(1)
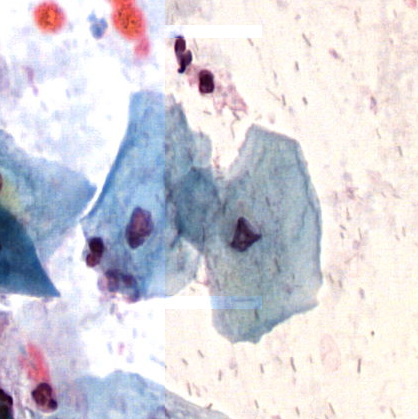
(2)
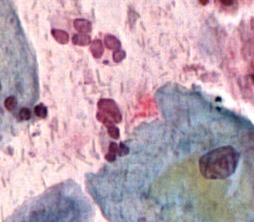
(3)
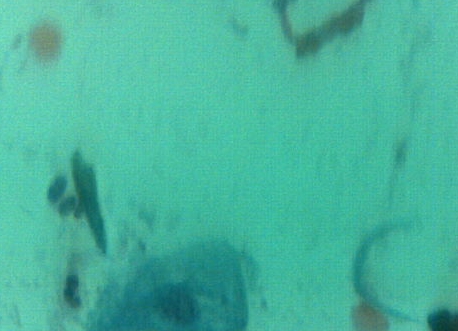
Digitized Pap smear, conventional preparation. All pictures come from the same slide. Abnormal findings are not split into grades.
Image 1: normal, NILM
Image 2: unsuitable for assessment
Image 3: normal, NILM